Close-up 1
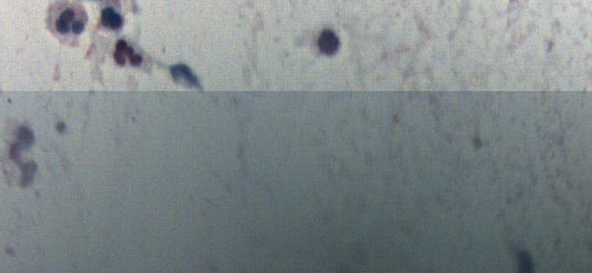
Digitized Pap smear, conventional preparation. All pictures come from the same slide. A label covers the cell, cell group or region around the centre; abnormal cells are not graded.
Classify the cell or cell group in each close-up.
Interpretation: not suitable for evaluation.
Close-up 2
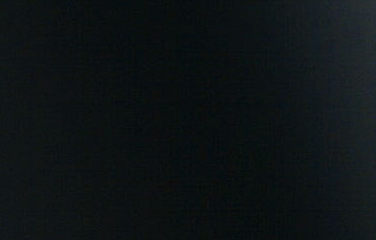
Not suitable for evaluation.
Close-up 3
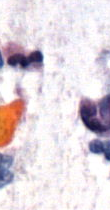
Seen here: not suitable for evaluation.
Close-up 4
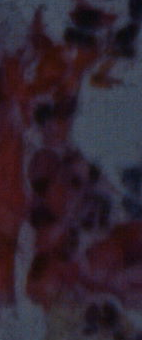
Read as not suitable for evaluation.
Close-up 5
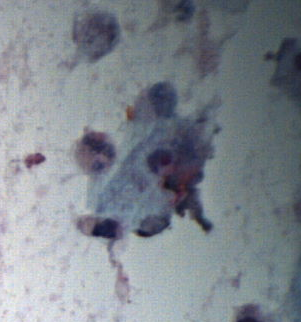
Read as not suitable for evaluation.
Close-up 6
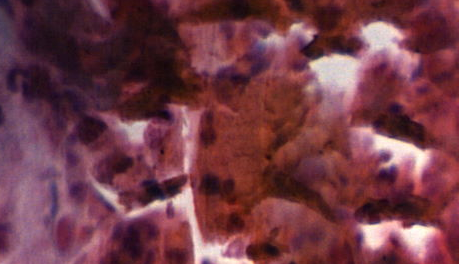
Interpretation: not suitable for evaluation.
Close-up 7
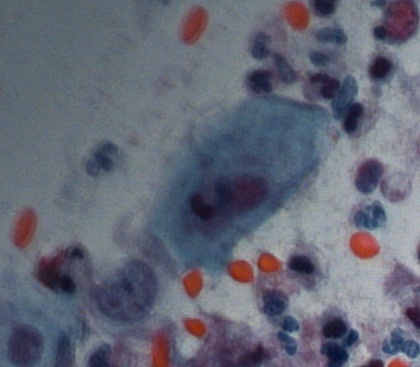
Interpretation: abnormal epithelial cells.
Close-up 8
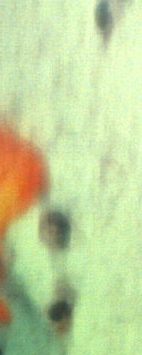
Read as not suitable for evaluation.